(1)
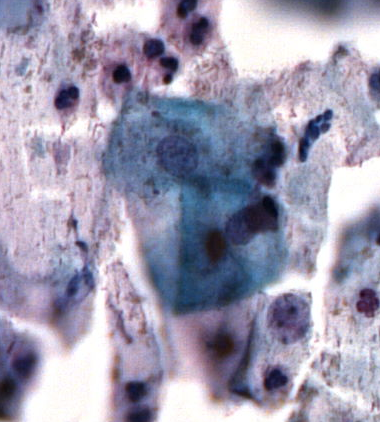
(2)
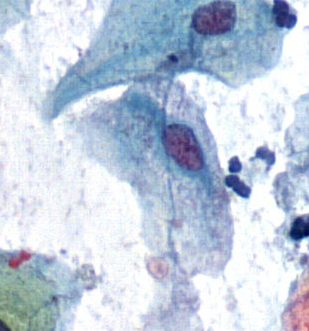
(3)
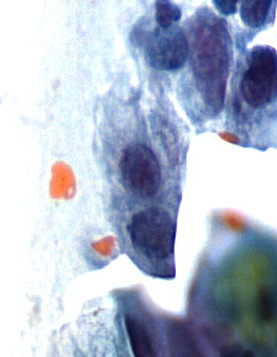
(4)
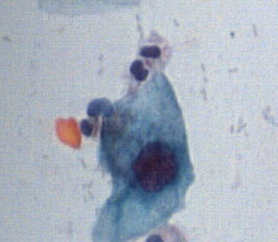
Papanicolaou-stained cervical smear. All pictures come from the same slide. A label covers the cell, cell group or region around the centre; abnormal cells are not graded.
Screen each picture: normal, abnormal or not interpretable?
Image 1: normal, NILM
Image 2: abnormal cells (epithelial cell abnormality)
Image 3: abnormal cells (epithelial cell abnormality)
Image 4: abnormal cells (epithelial cell abnormality)